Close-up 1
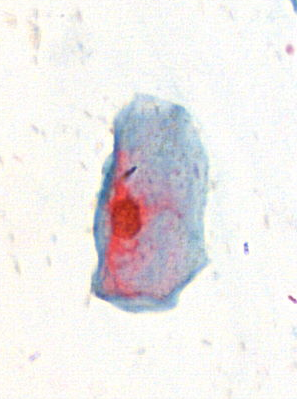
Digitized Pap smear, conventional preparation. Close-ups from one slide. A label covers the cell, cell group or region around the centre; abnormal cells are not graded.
{"screening_result": "normal cells (NILM)"}
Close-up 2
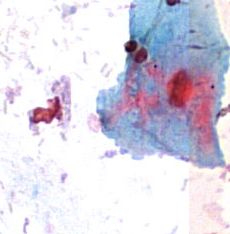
{"screening_result": "normal cells (NILM)"}